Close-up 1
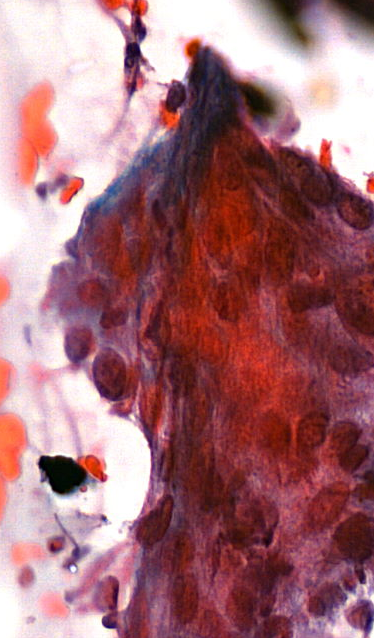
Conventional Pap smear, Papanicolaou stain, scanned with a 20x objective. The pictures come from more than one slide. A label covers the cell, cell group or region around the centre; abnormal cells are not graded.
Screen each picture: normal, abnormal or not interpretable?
Seen here: not suitable for evaluation.
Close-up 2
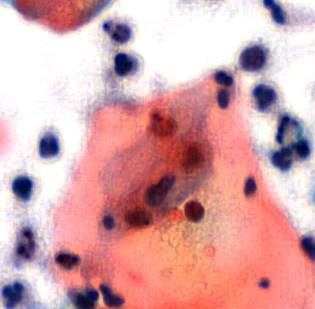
Read as normal cells (NILM).
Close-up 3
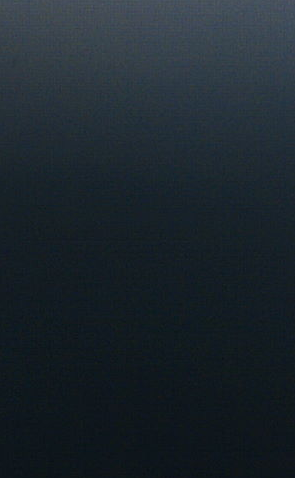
Not suitable for evaluation.
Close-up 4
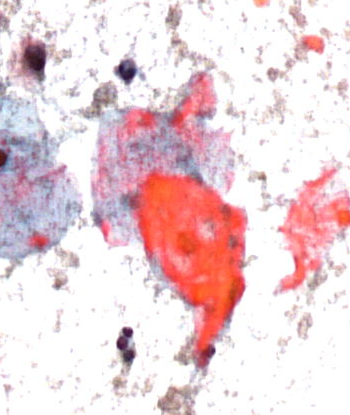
Normal cells (NILM).